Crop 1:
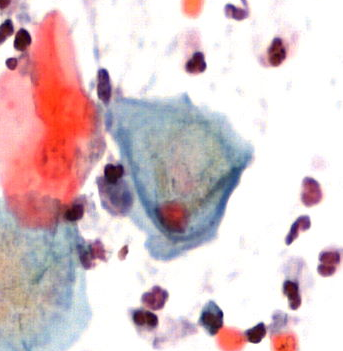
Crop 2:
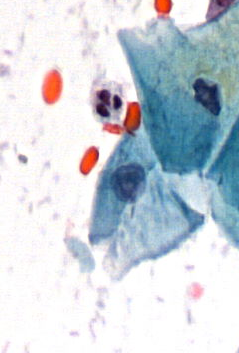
Digitized Pap smear, conventional preparation.
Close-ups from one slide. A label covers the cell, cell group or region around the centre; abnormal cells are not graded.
{"crop_1": "normal cells (NILM)", "crop_2": "normal cells (NILM)"}